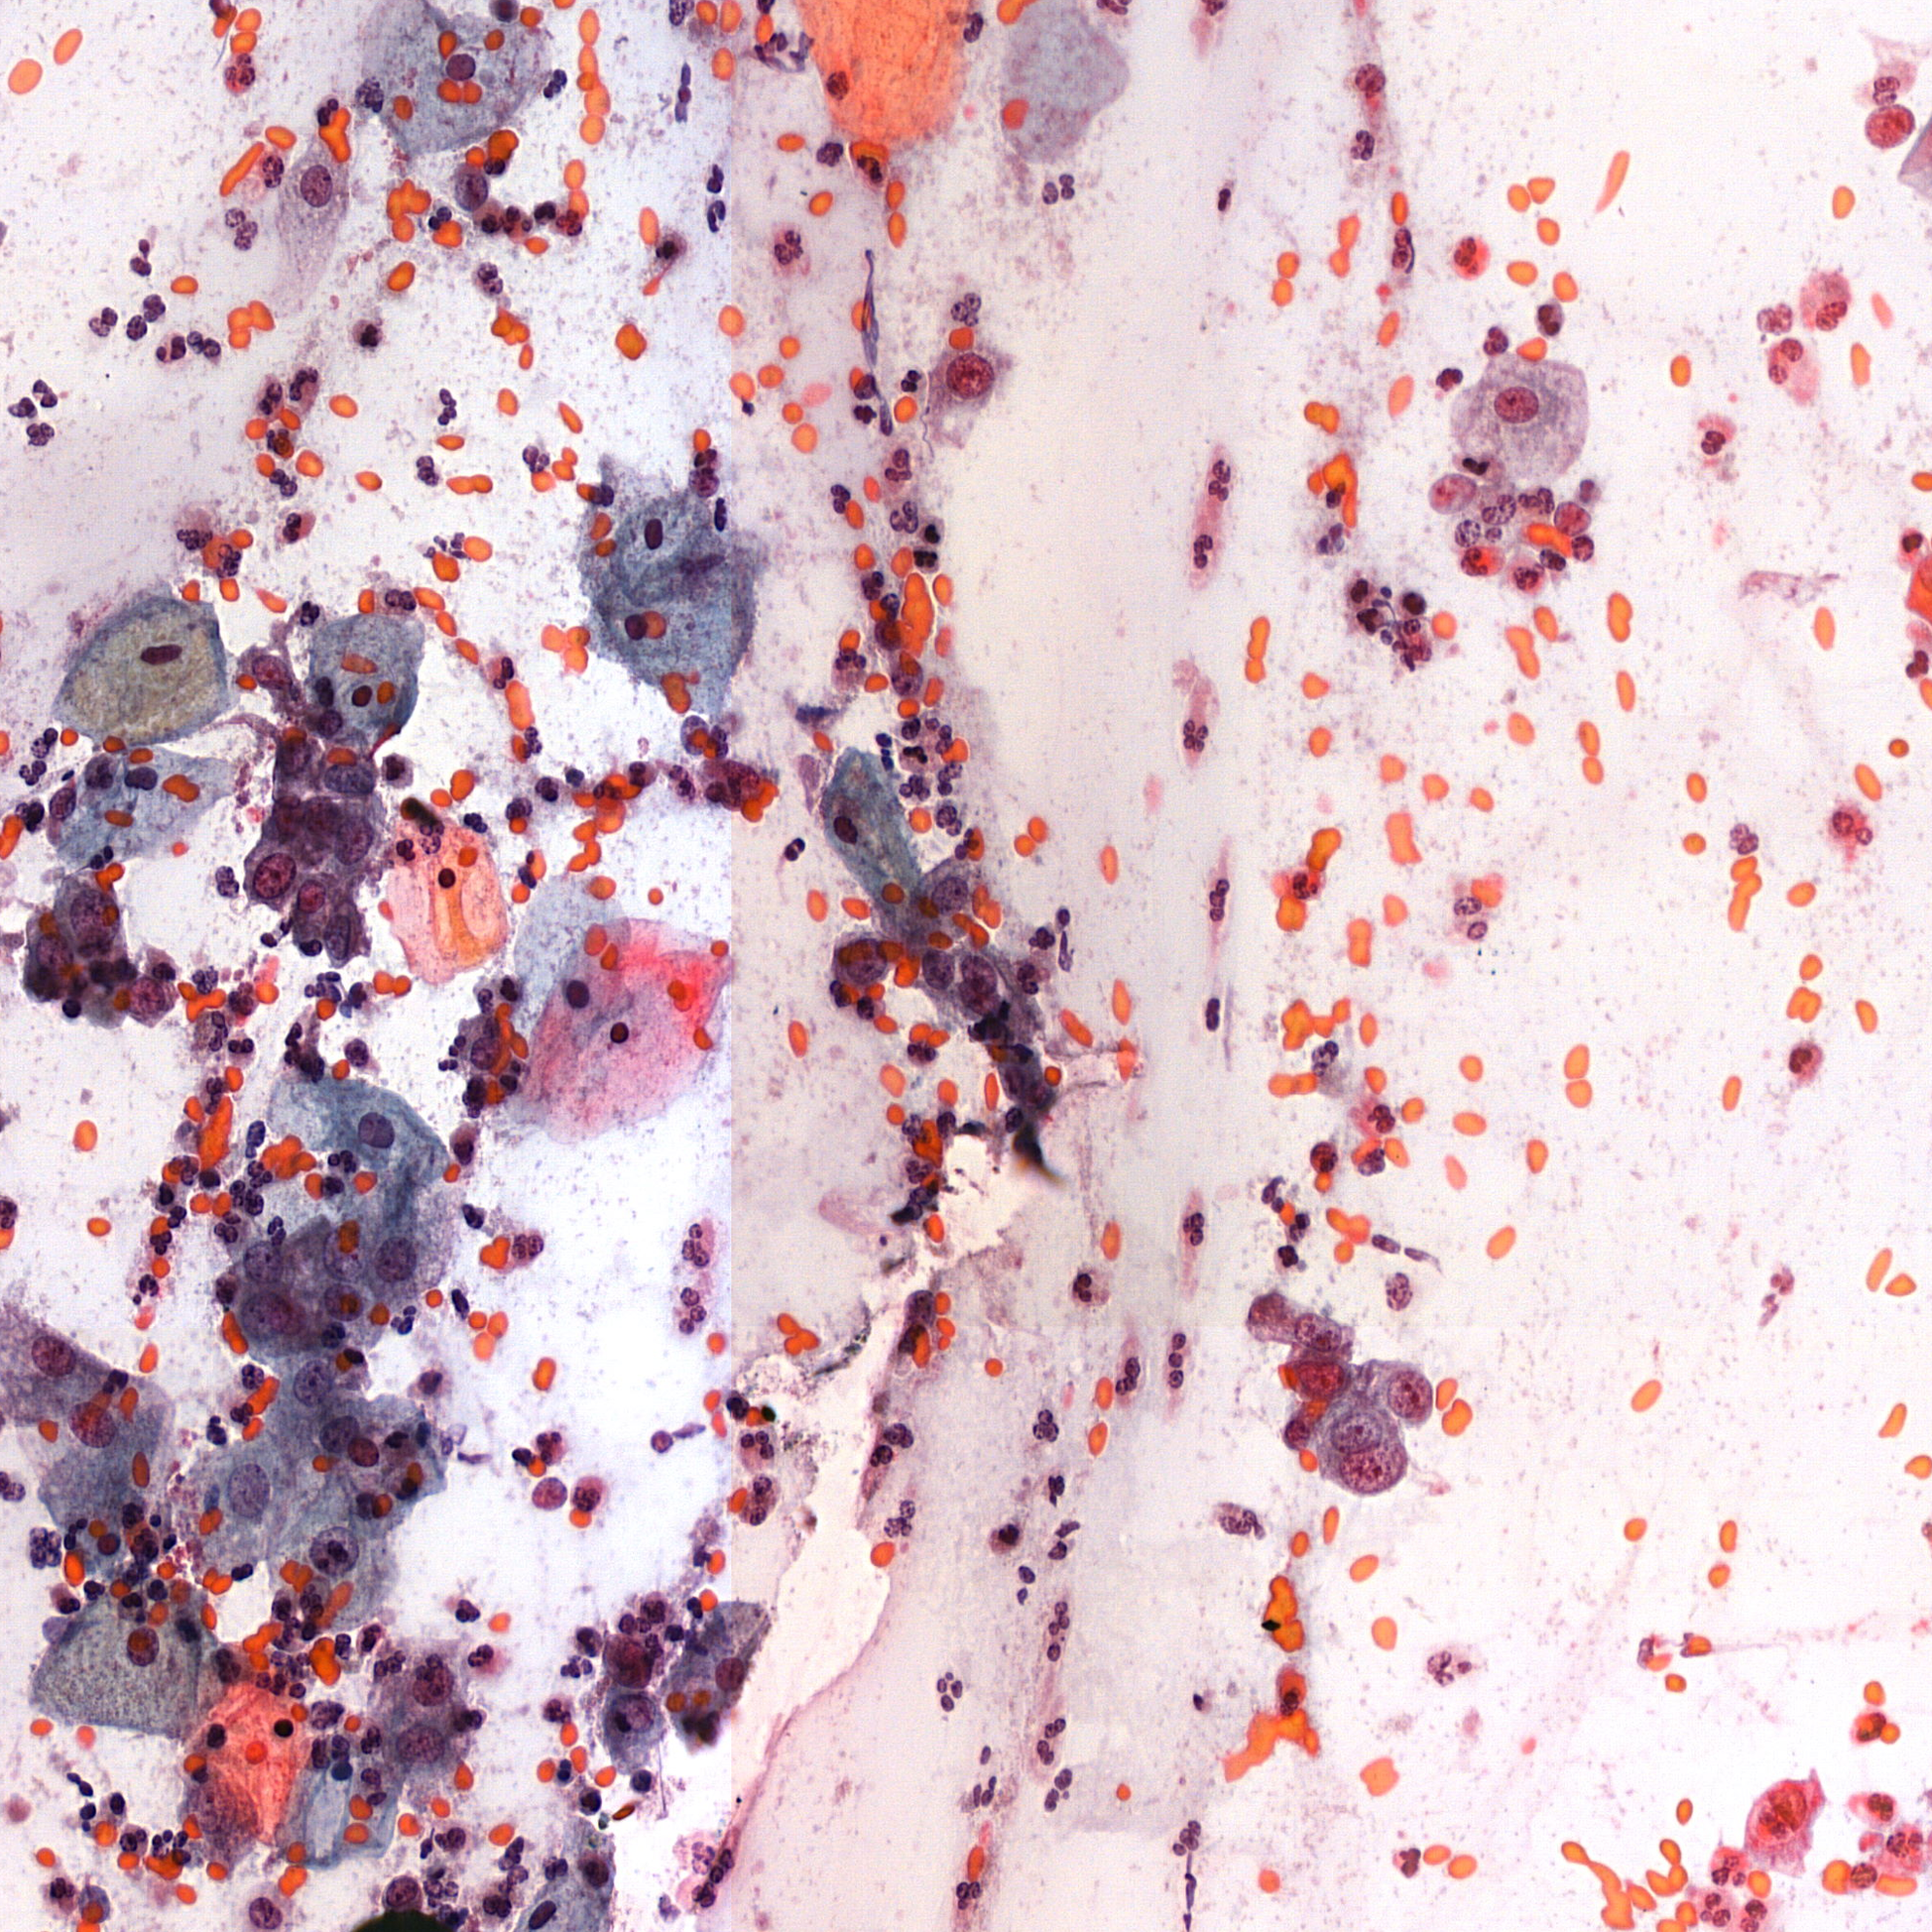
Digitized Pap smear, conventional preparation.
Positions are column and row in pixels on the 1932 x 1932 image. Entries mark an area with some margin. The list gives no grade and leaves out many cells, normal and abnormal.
Normal, NILM: column 1515, row 431; column 671, row 613; column 145, row 668; column 619, row 1044
Unsuitable for assessment: column 1920, row 599